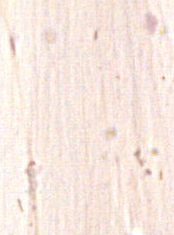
Digitized Pap smear, conventional preparation.
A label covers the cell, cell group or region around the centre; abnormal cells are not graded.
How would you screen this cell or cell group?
Not interpretable.